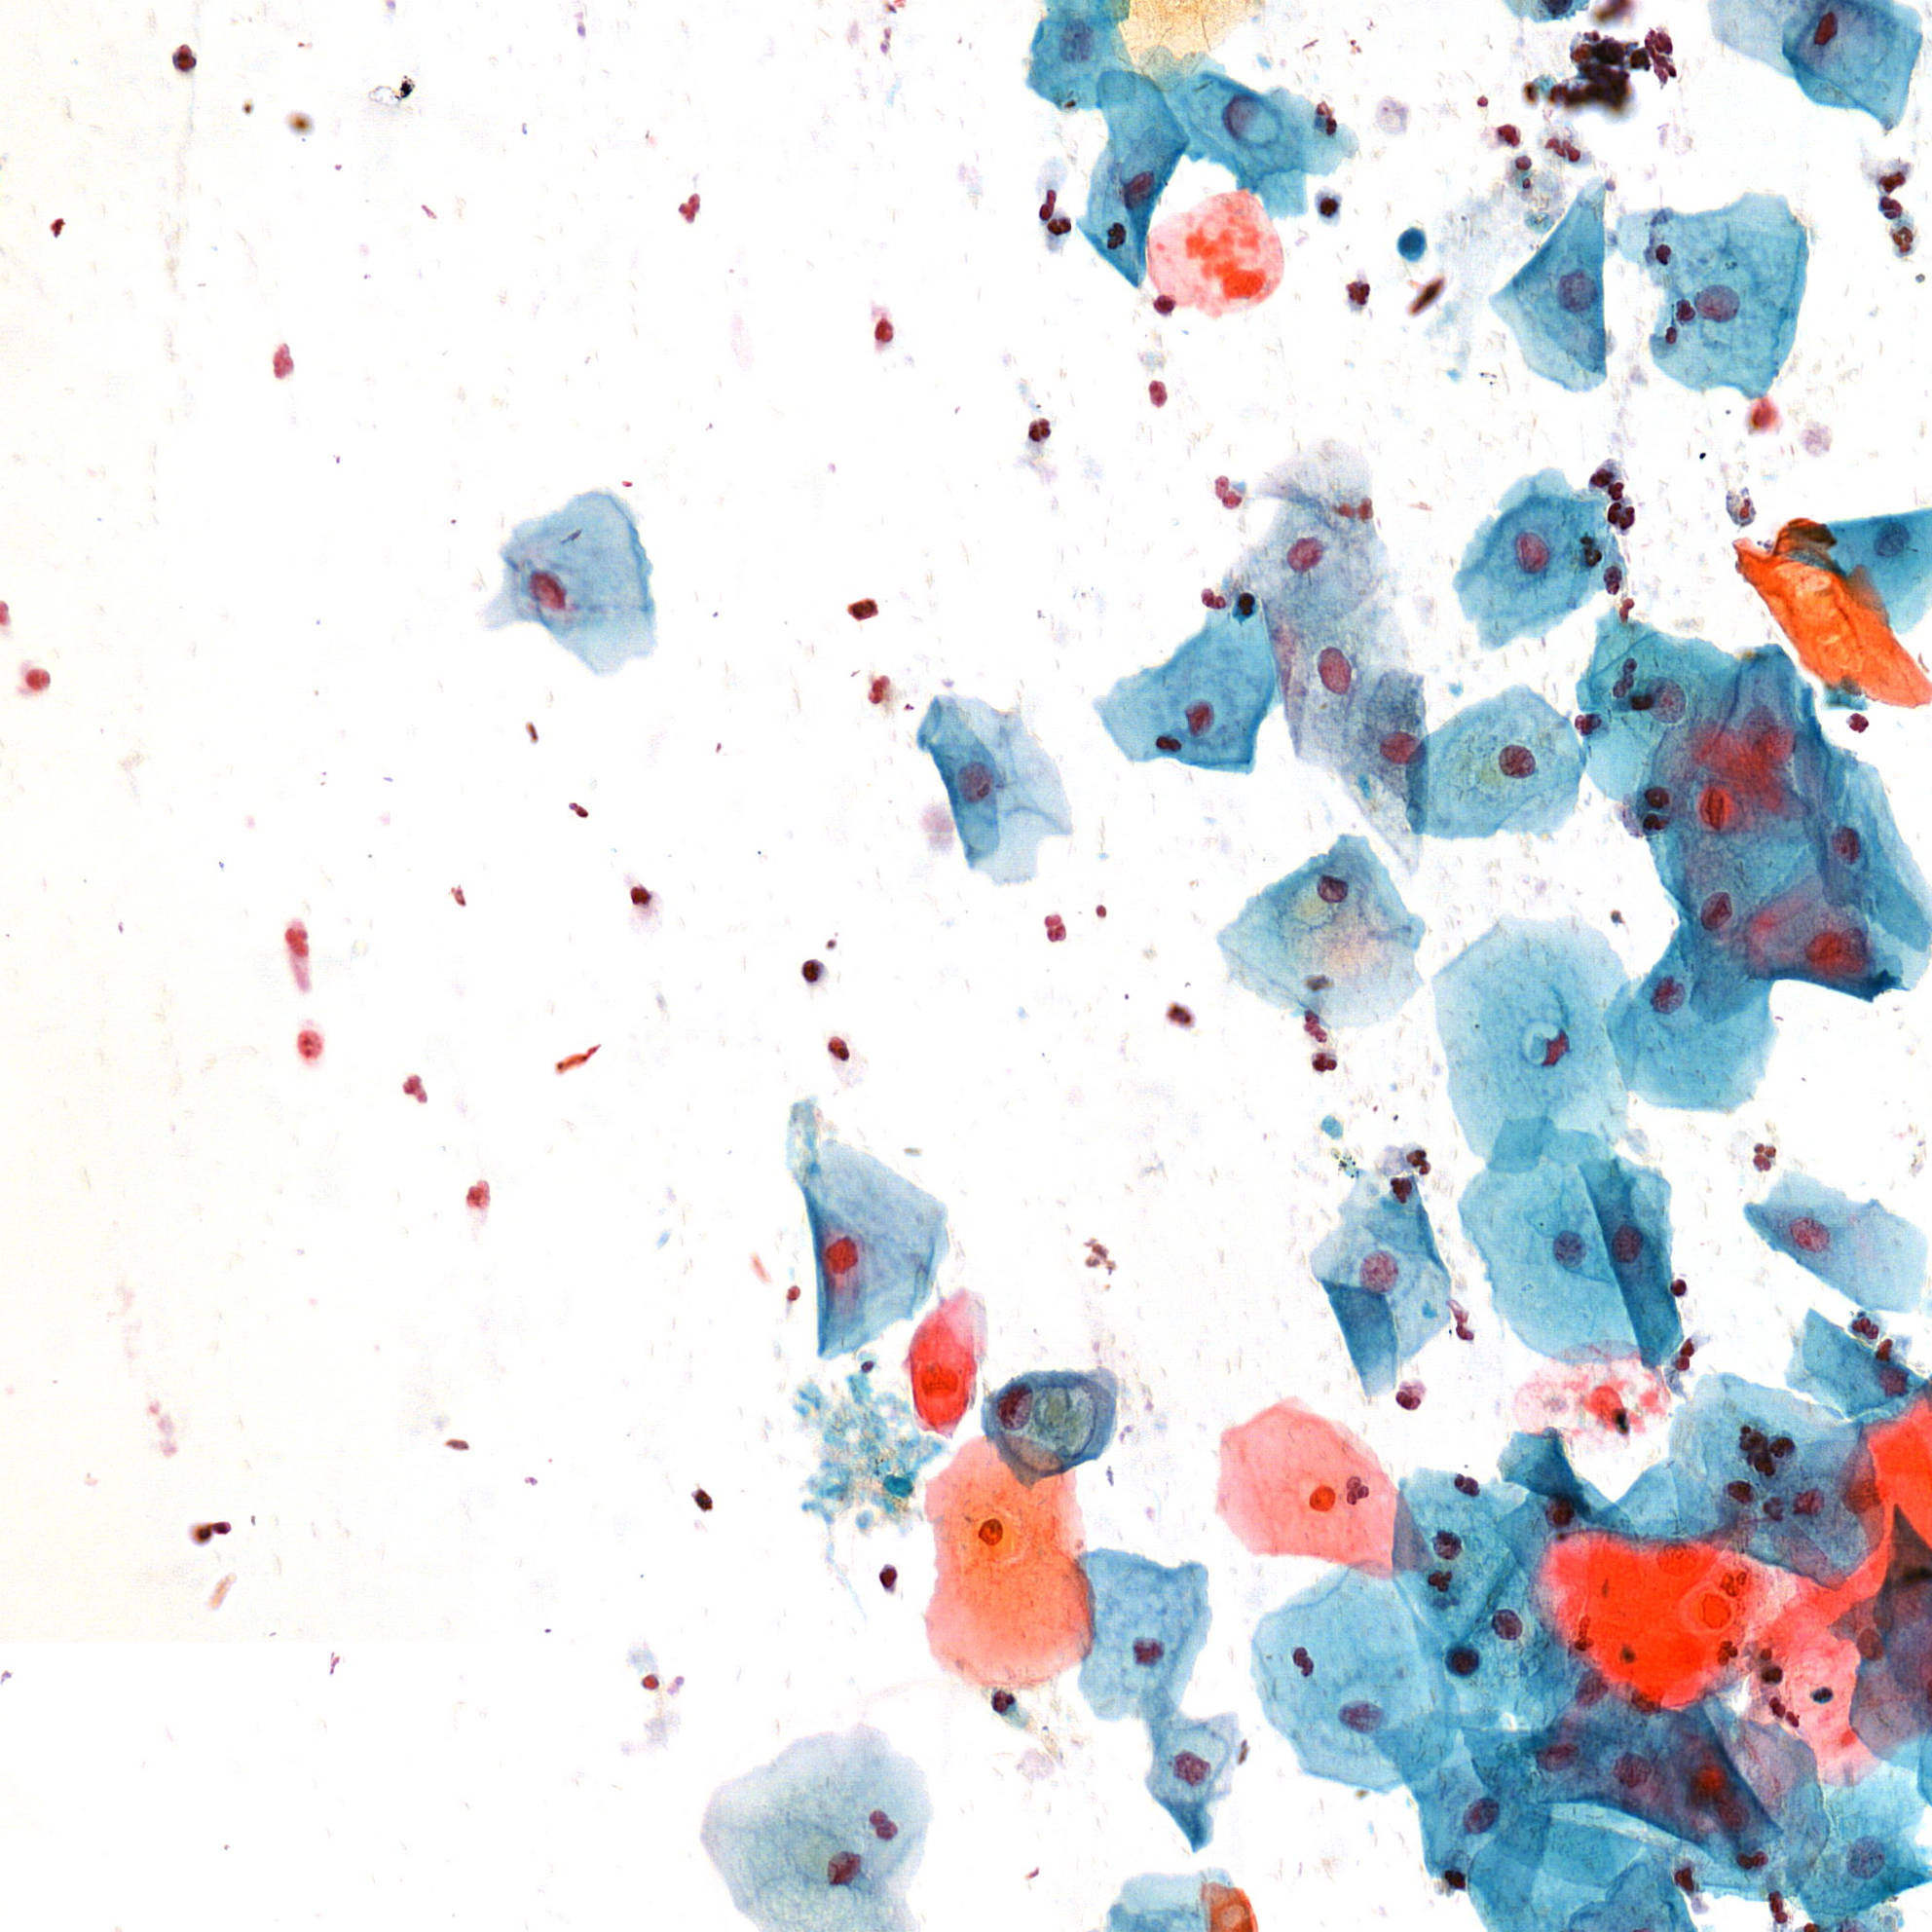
Conventional Pap smear, Papanicolaou stain, scanned with a 20x objective.
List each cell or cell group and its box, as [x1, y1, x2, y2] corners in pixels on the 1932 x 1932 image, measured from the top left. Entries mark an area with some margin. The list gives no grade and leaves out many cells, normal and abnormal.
Negative for intraepithelial lesion or malignancy (NILM): [1633, 0, 1931, 209]; [1366, 382, 1697, 732]; [409, 398, 746, 765]; [829, 604, 1148, 970]; [1237, 1097, 1533, 1466]